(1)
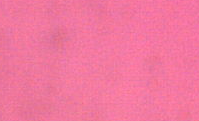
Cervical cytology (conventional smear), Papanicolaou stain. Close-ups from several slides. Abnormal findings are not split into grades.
Screening result: unsuitable for assessment
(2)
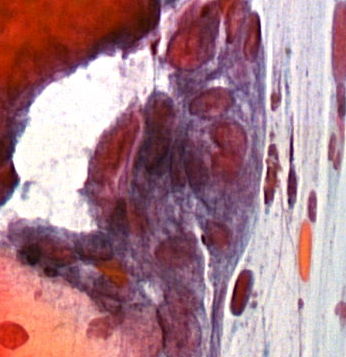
Screening result: abnormal epithelial cells
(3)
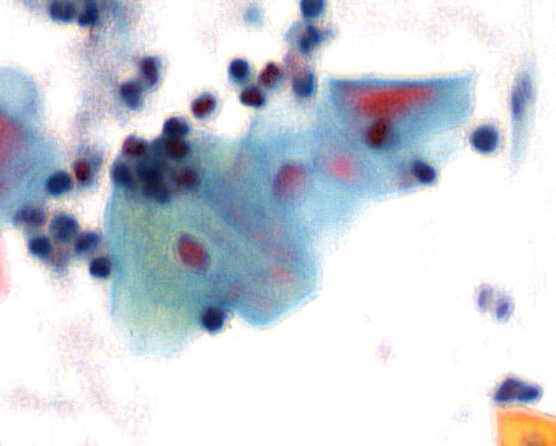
Screening result: negative for intraepithelial lesion or malignancy (NILM)
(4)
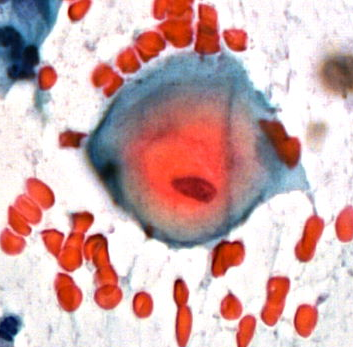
Screening result: negative for intraepithelial lesion or malignancy (NILM)
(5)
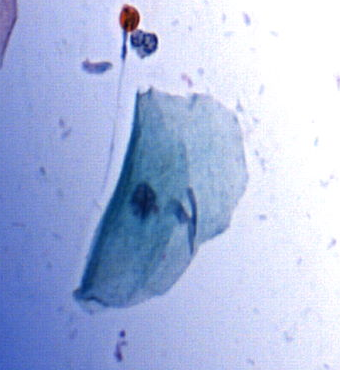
Screening result: negative for intraepithelial lesion or malignancy (NILM)
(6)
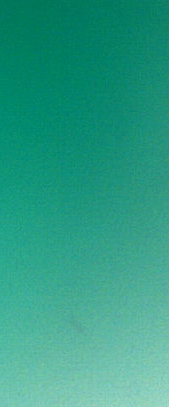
Screening result: unsuitable for assessment
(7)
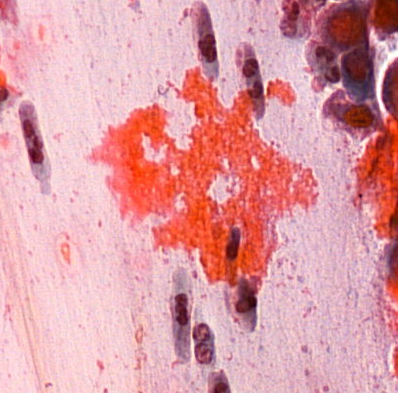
Screening result: unsuitable for assessment
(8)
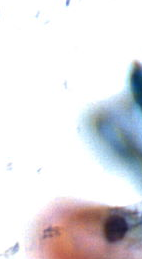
Screening result: unsuitable for assessment